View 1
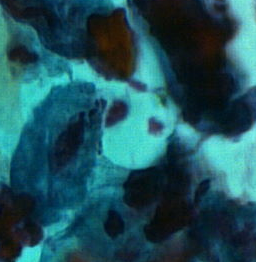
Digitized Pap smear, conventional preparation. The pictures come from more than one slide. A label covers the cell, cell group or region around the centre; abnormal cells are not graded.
Screening result: epithelial cell abnormality
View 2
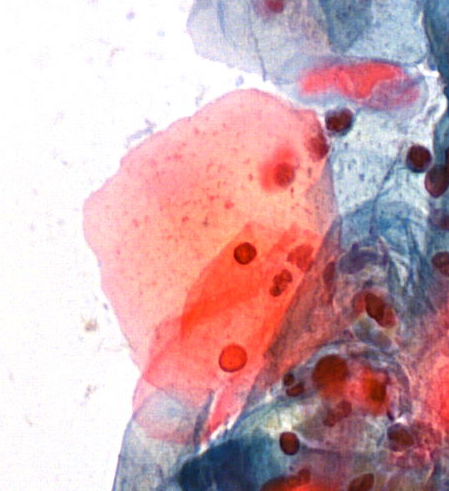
Screening result: normal, NILM
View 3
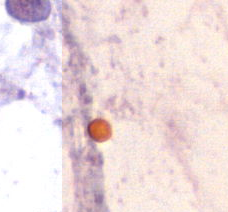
Screening result: not interpretable
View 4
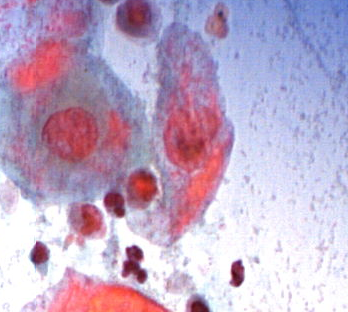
Screening result: epithelial cell abnormality